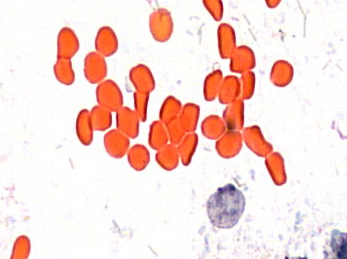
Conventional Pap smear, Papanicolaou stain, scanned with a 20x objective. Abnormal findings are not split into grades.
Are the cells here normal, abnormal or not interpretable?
Interpretation: not suitable for evaluation.